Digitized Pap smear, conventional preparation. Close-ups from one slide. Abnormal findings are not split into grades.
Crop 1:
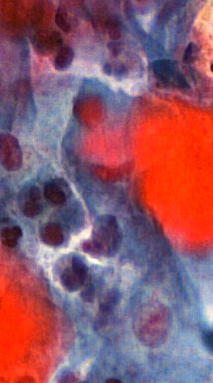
Screening result: negative for intraepithelial lesion or malignancy (NILM)
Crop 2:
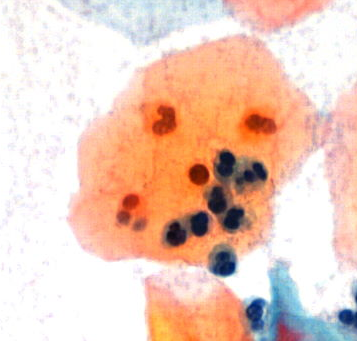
Screening result: negative for intraepithelial lesion or malignancy (NILM)
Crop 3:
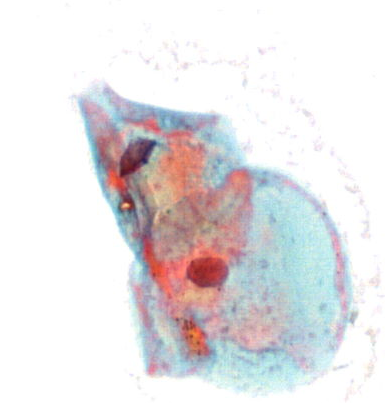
Screening result: negative for intraepithelial lesion or malignancy (NILM)
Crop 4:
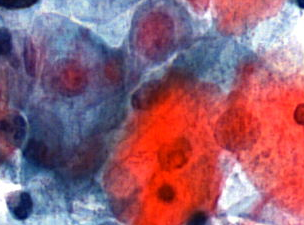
Screening result: abnormal epithelial cells